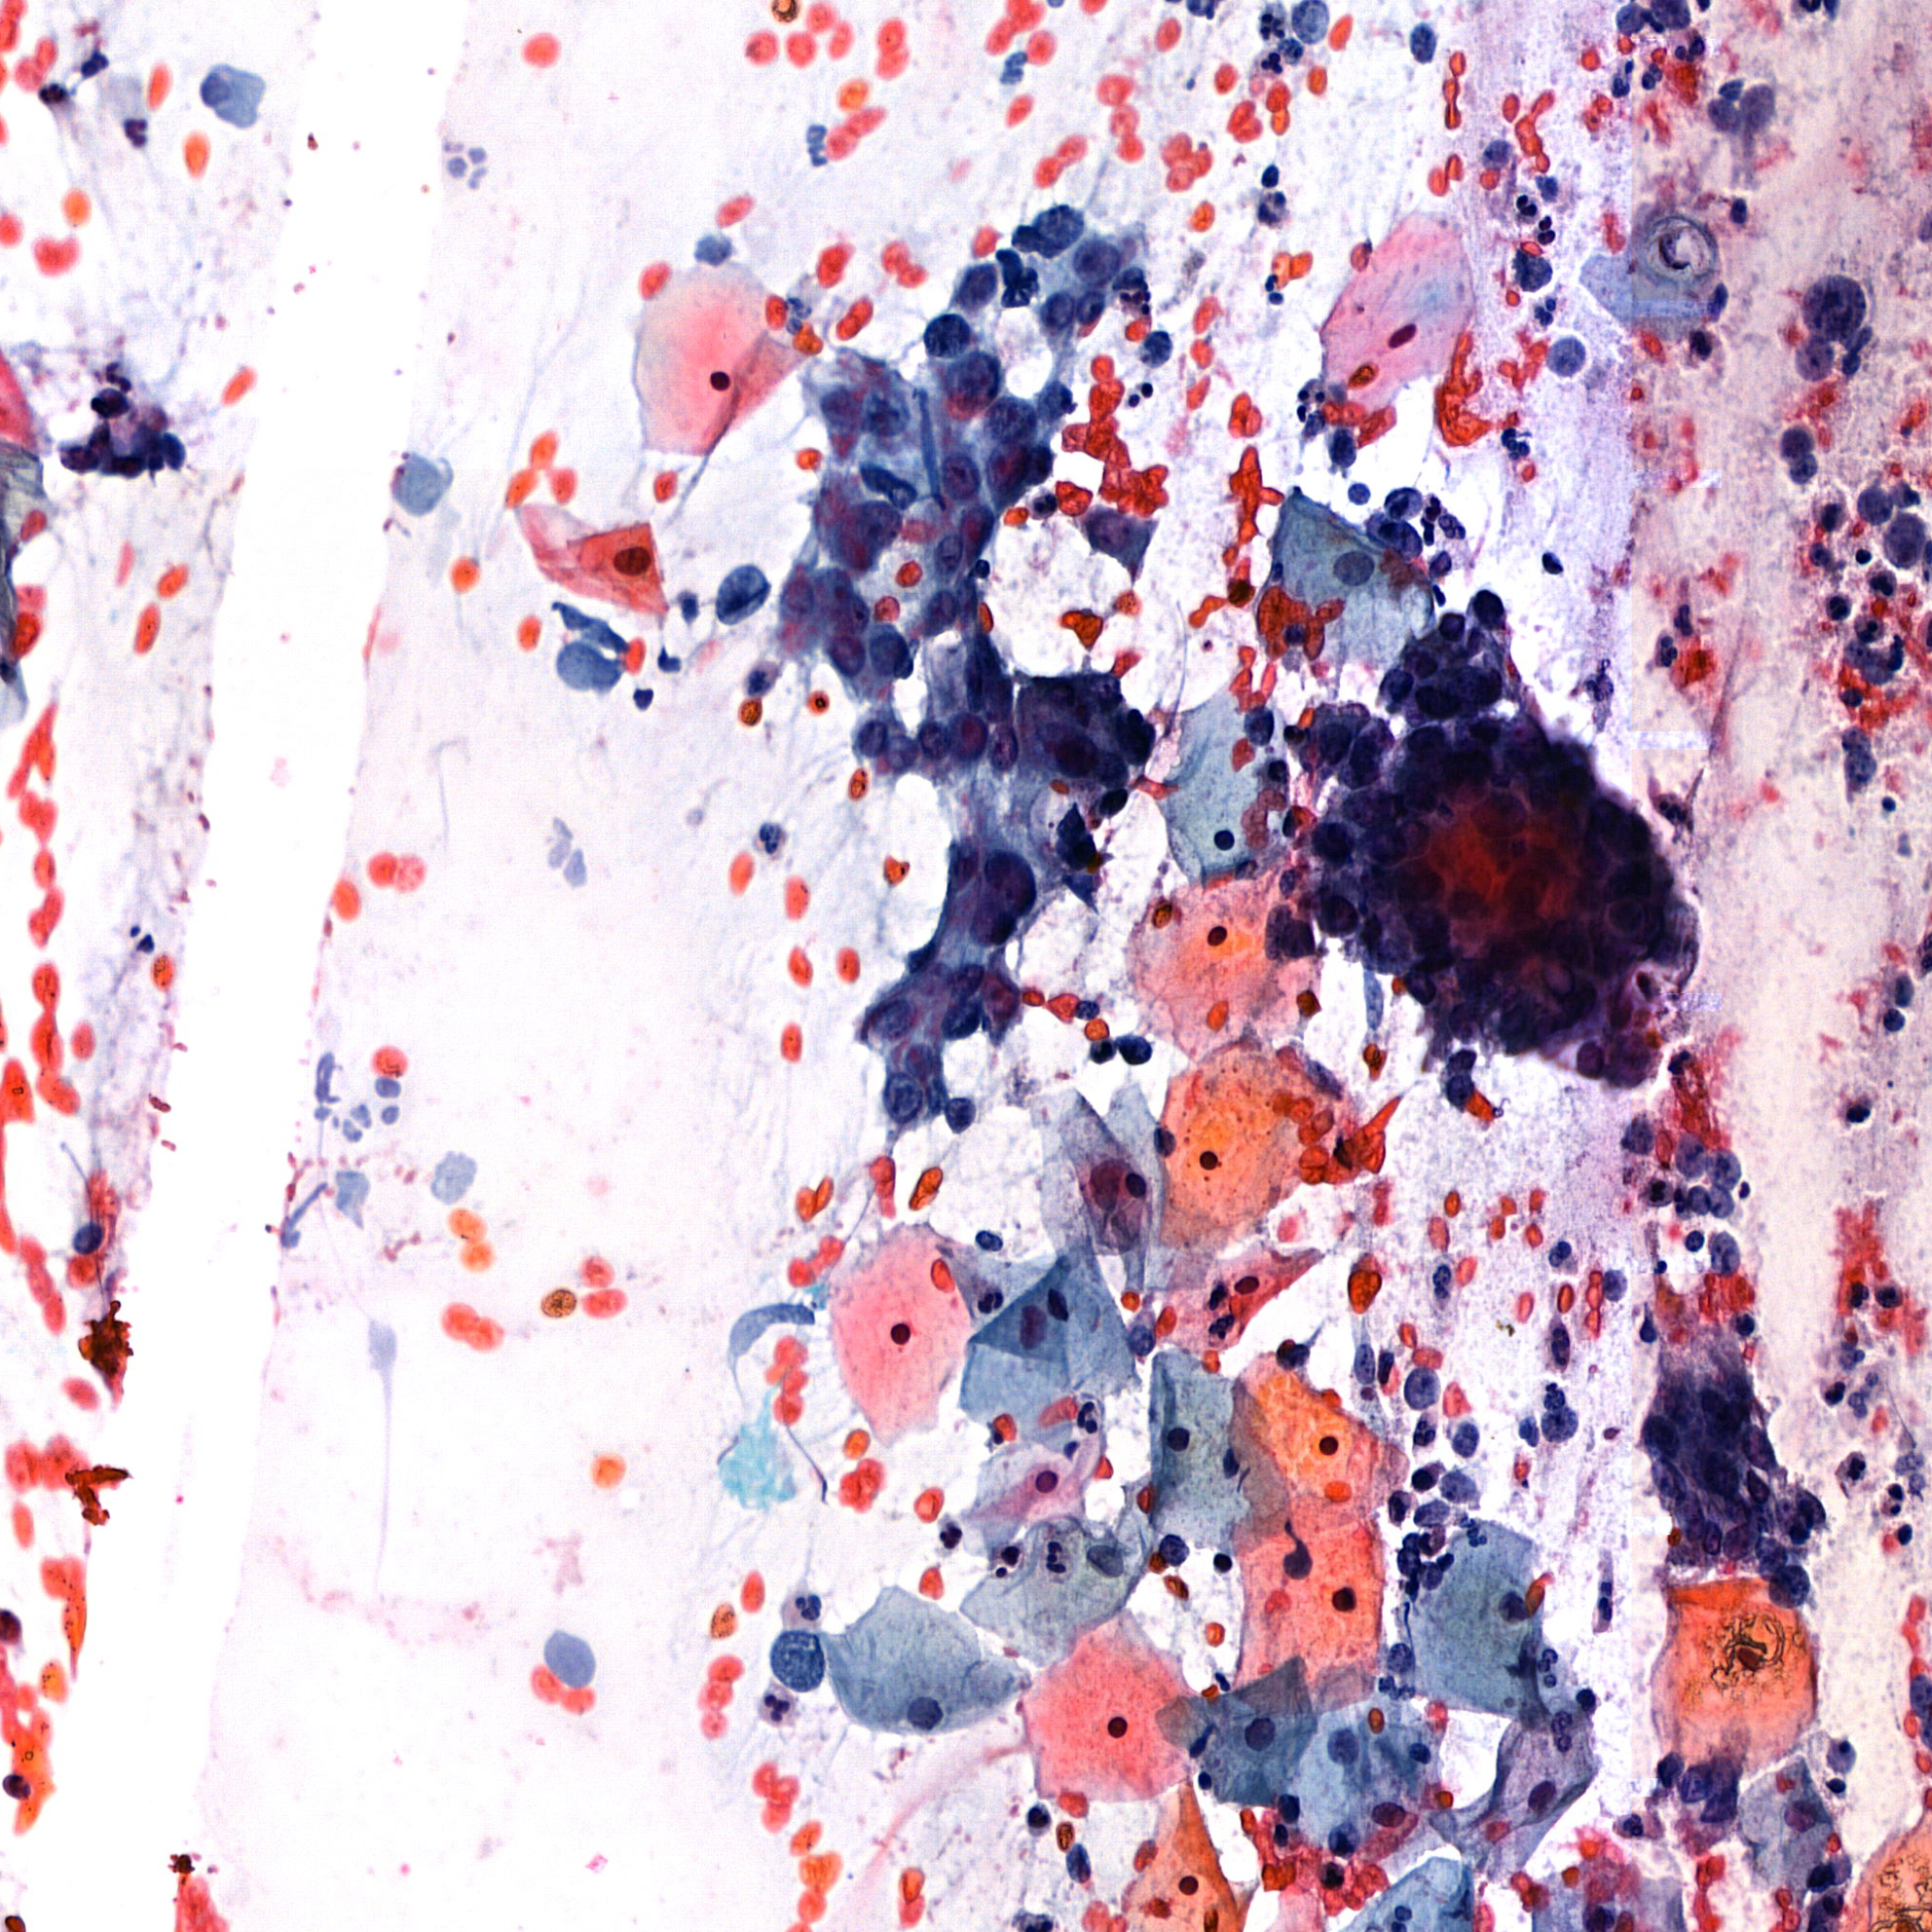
Digitized Pap smear, conventional preparation.
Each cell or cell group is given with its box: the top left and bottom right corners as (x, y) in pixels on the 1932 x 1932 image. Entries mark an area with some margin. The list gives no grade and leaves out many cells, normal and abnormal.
1. No epithelial abnormality (NILM): (1230, 125), (1574, 502)
2. Abnormal cells (epithelial cell abnormality): (1185, 411), (1523, 752)
3. No epithelial abnormality (NILM): (744, 1137), (1219, 1527)